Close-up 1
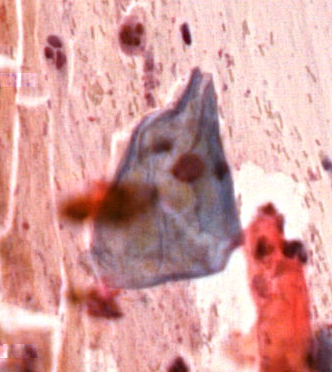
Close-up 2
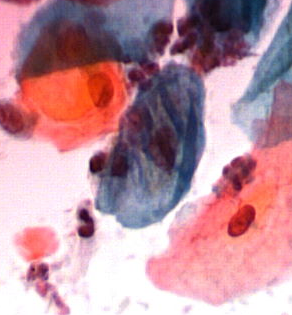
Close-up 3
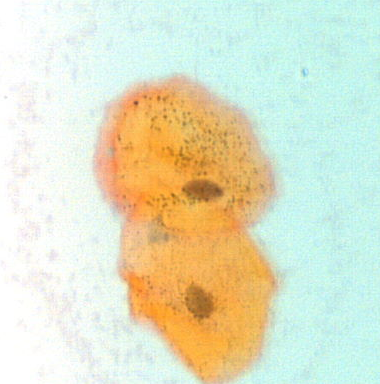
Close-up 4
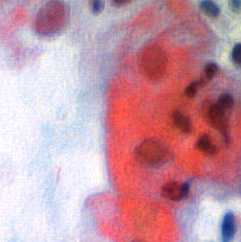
Conventional Pap smear, Papanicolaou stain, scanned with a 20x objective.
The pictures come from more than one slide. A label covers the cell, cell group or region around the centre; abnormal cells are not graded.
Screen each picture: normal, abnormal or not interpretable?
Close-up 1: no epithelial abnormality (NILM)
Close-up 2: no epithelial abnormality (NILM)
Close-up 3: no epithelial abnormality (NILM)
Close-up 4: unsuitable for assessment